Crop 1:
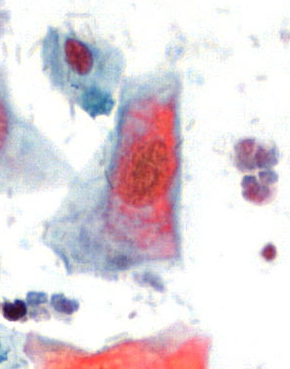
Conventional Pap smear, Papanicolaou stain, scanned with a 20x objective.
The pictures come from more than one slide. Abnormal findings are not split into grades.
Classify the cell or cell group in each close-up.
Classified as not suitable for evaluation.
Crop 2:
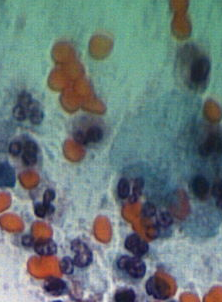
Interpretation: not suitable for evaluation.
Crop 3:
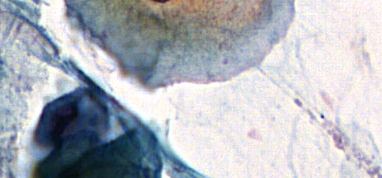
Read as not suitable for evaluation.
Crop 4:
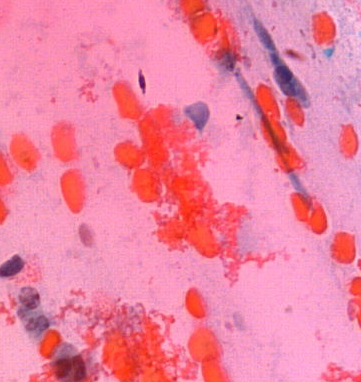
Seen here: not suitable for evaluation.
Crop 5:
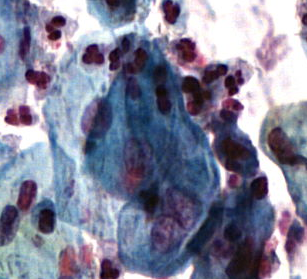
Epithelial cell abnormality.
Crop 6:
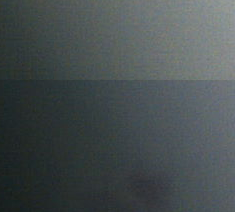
Not suitable for evaluation.